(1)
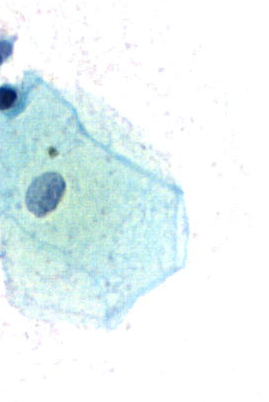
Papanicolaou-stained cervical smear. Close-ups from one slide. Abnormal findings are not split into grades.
Screening result: normal cells (NILM)
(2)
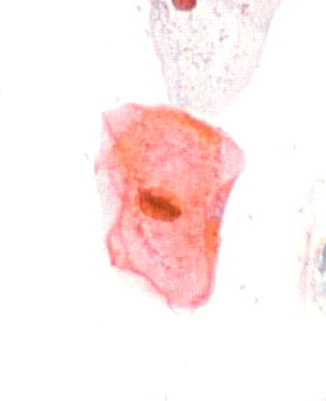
Screening result: normal cells (NILM)
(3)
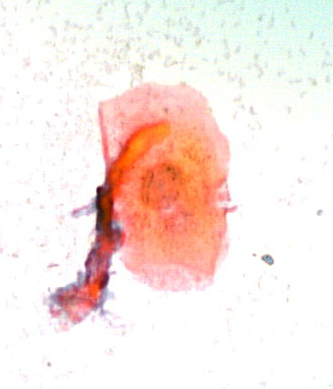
Screening result: normal cells (NILM)
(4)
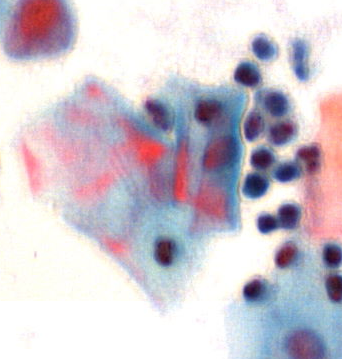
Screening result: normal cells (NILM)